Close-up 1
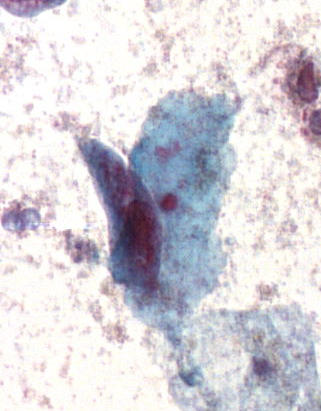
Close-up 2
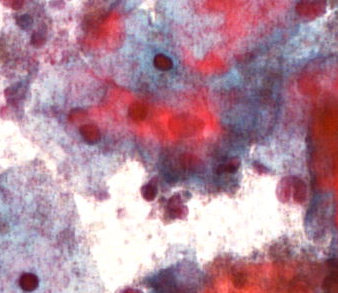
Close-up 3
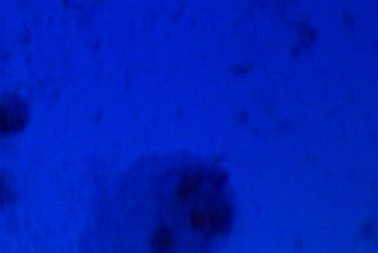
Cervical cytology (conventional smear), Papanicolaou stain.
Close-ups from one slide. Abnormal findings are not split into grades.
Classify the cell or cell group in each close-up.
Close-up 1: not suitable for evaluation
Close-up 2: negative for intraepithelial lesion or malignancy (NILM)
Close-up 3: not suitable for evaluation